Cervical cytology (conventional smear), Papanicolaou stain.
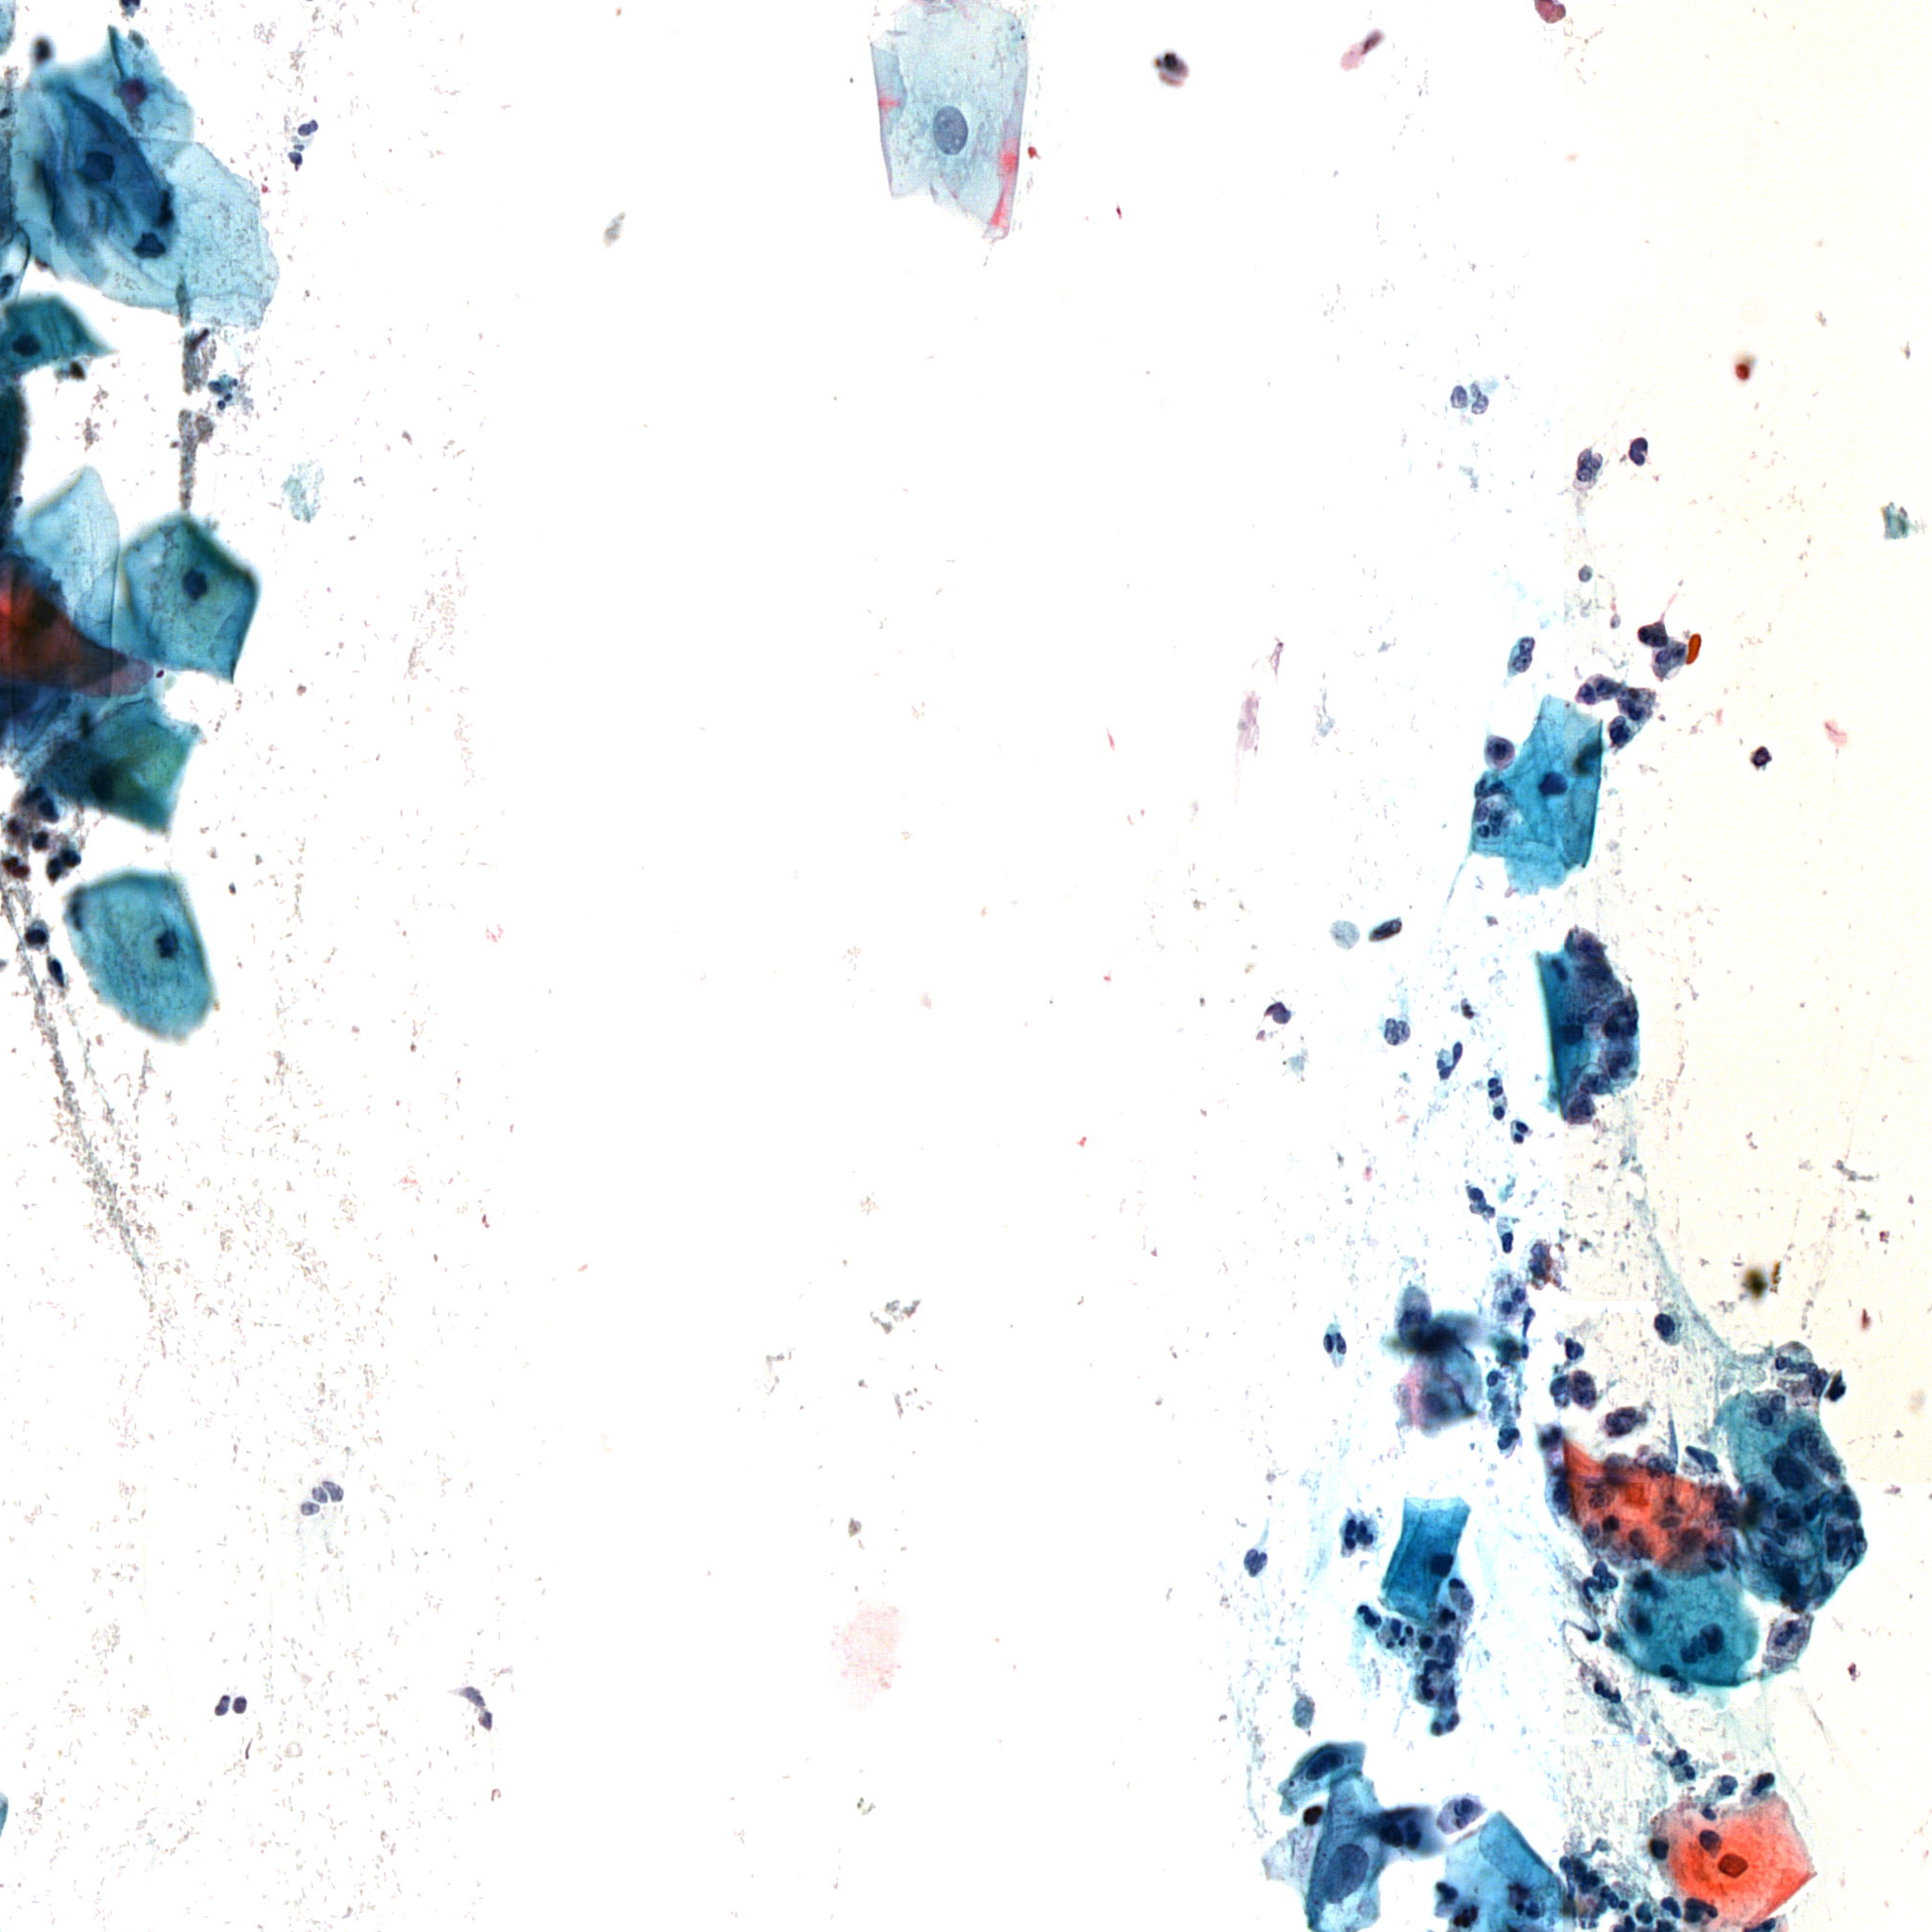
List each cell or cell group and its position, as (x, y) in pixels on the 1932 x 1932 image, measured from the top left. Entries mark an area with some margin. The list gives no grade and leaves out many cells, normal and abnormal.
Normal cells (NILM) at (952, 149)
Normal cells (NILM) at (181, 213)
Normal cells (NILM) at (1534, 798)
Normal cells (NILM) at (135, 959)
Normal cells (NILM) at (1426, 1589)
Abnormal epithelial cells at (1342, 1822)
Normal cells (NILM) at (1733, 1872)
Normal cells (NILM) at (1499, 1879)